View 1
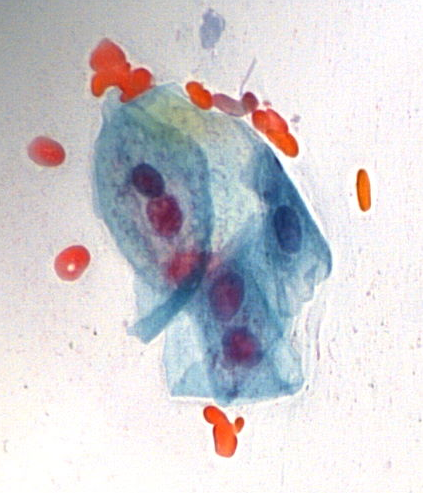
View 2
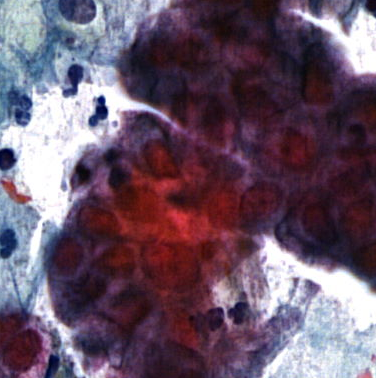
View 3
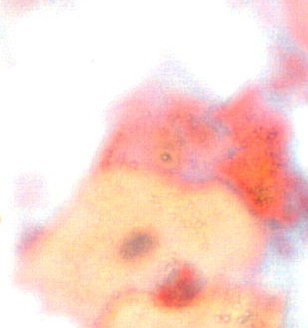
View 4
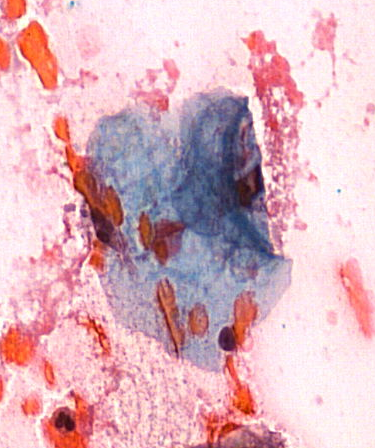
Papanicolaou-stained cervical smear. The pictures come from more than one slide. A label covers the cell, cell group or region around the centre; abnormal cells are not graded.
View 1: no epithelial abnormality (NILM)
View 2: no epithelial abnormality (NILM)
View 3: not suitable for evaluation
View 4: no epithelial abnormality (NILM)